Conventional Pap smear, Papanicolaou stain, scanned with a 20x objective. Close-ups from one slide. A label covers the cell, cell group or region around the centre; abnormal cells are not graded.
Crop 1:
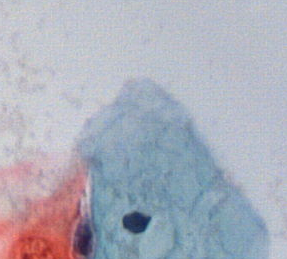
{"screening_result": "normal cells (NILM)"}
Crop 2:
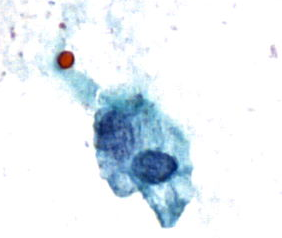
{"screening_result": "abnormal cells (epithelial cell abnormality)"}
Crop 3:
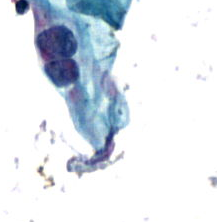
{"screening_result": "abnormal cells (epithelial cell abnormality)"}